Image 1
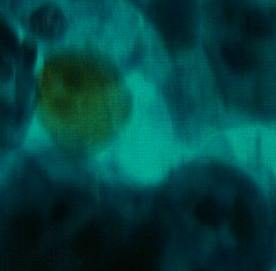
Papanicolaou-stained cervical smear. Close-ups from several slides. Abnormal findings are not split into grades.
Screening result: not suitable for evaluation
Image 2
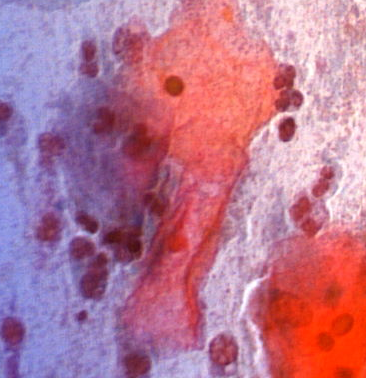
Screening result: negative for intraepithelial lesion or malignancy (NILM)
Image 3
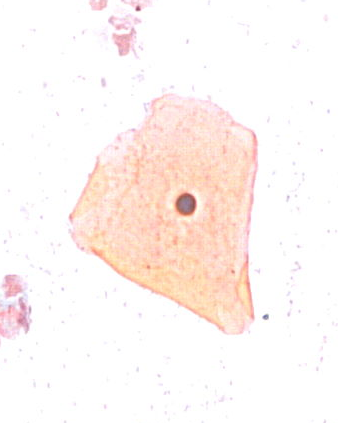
Screening result: negative for intraepithelial lesion or malignancy (NILM)
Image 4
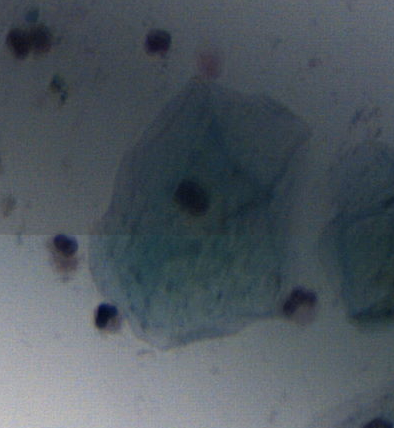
Screening result: negative for intraepithelial lesion or malignancy (NILM)